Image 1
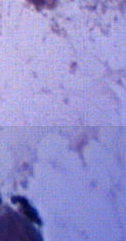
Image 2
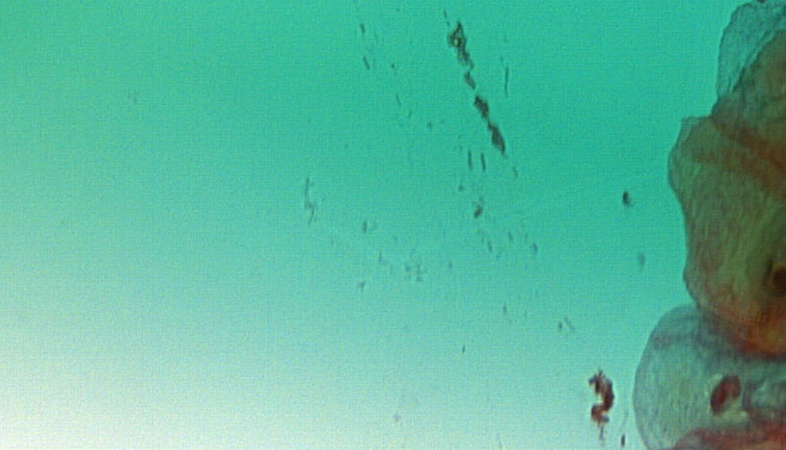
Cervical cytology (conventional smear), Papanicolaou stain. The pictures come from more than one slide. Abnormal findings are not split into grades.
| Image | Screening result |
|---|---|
| 1 | not suitable for evaluation |
| 2 | not suitable for evaluation |